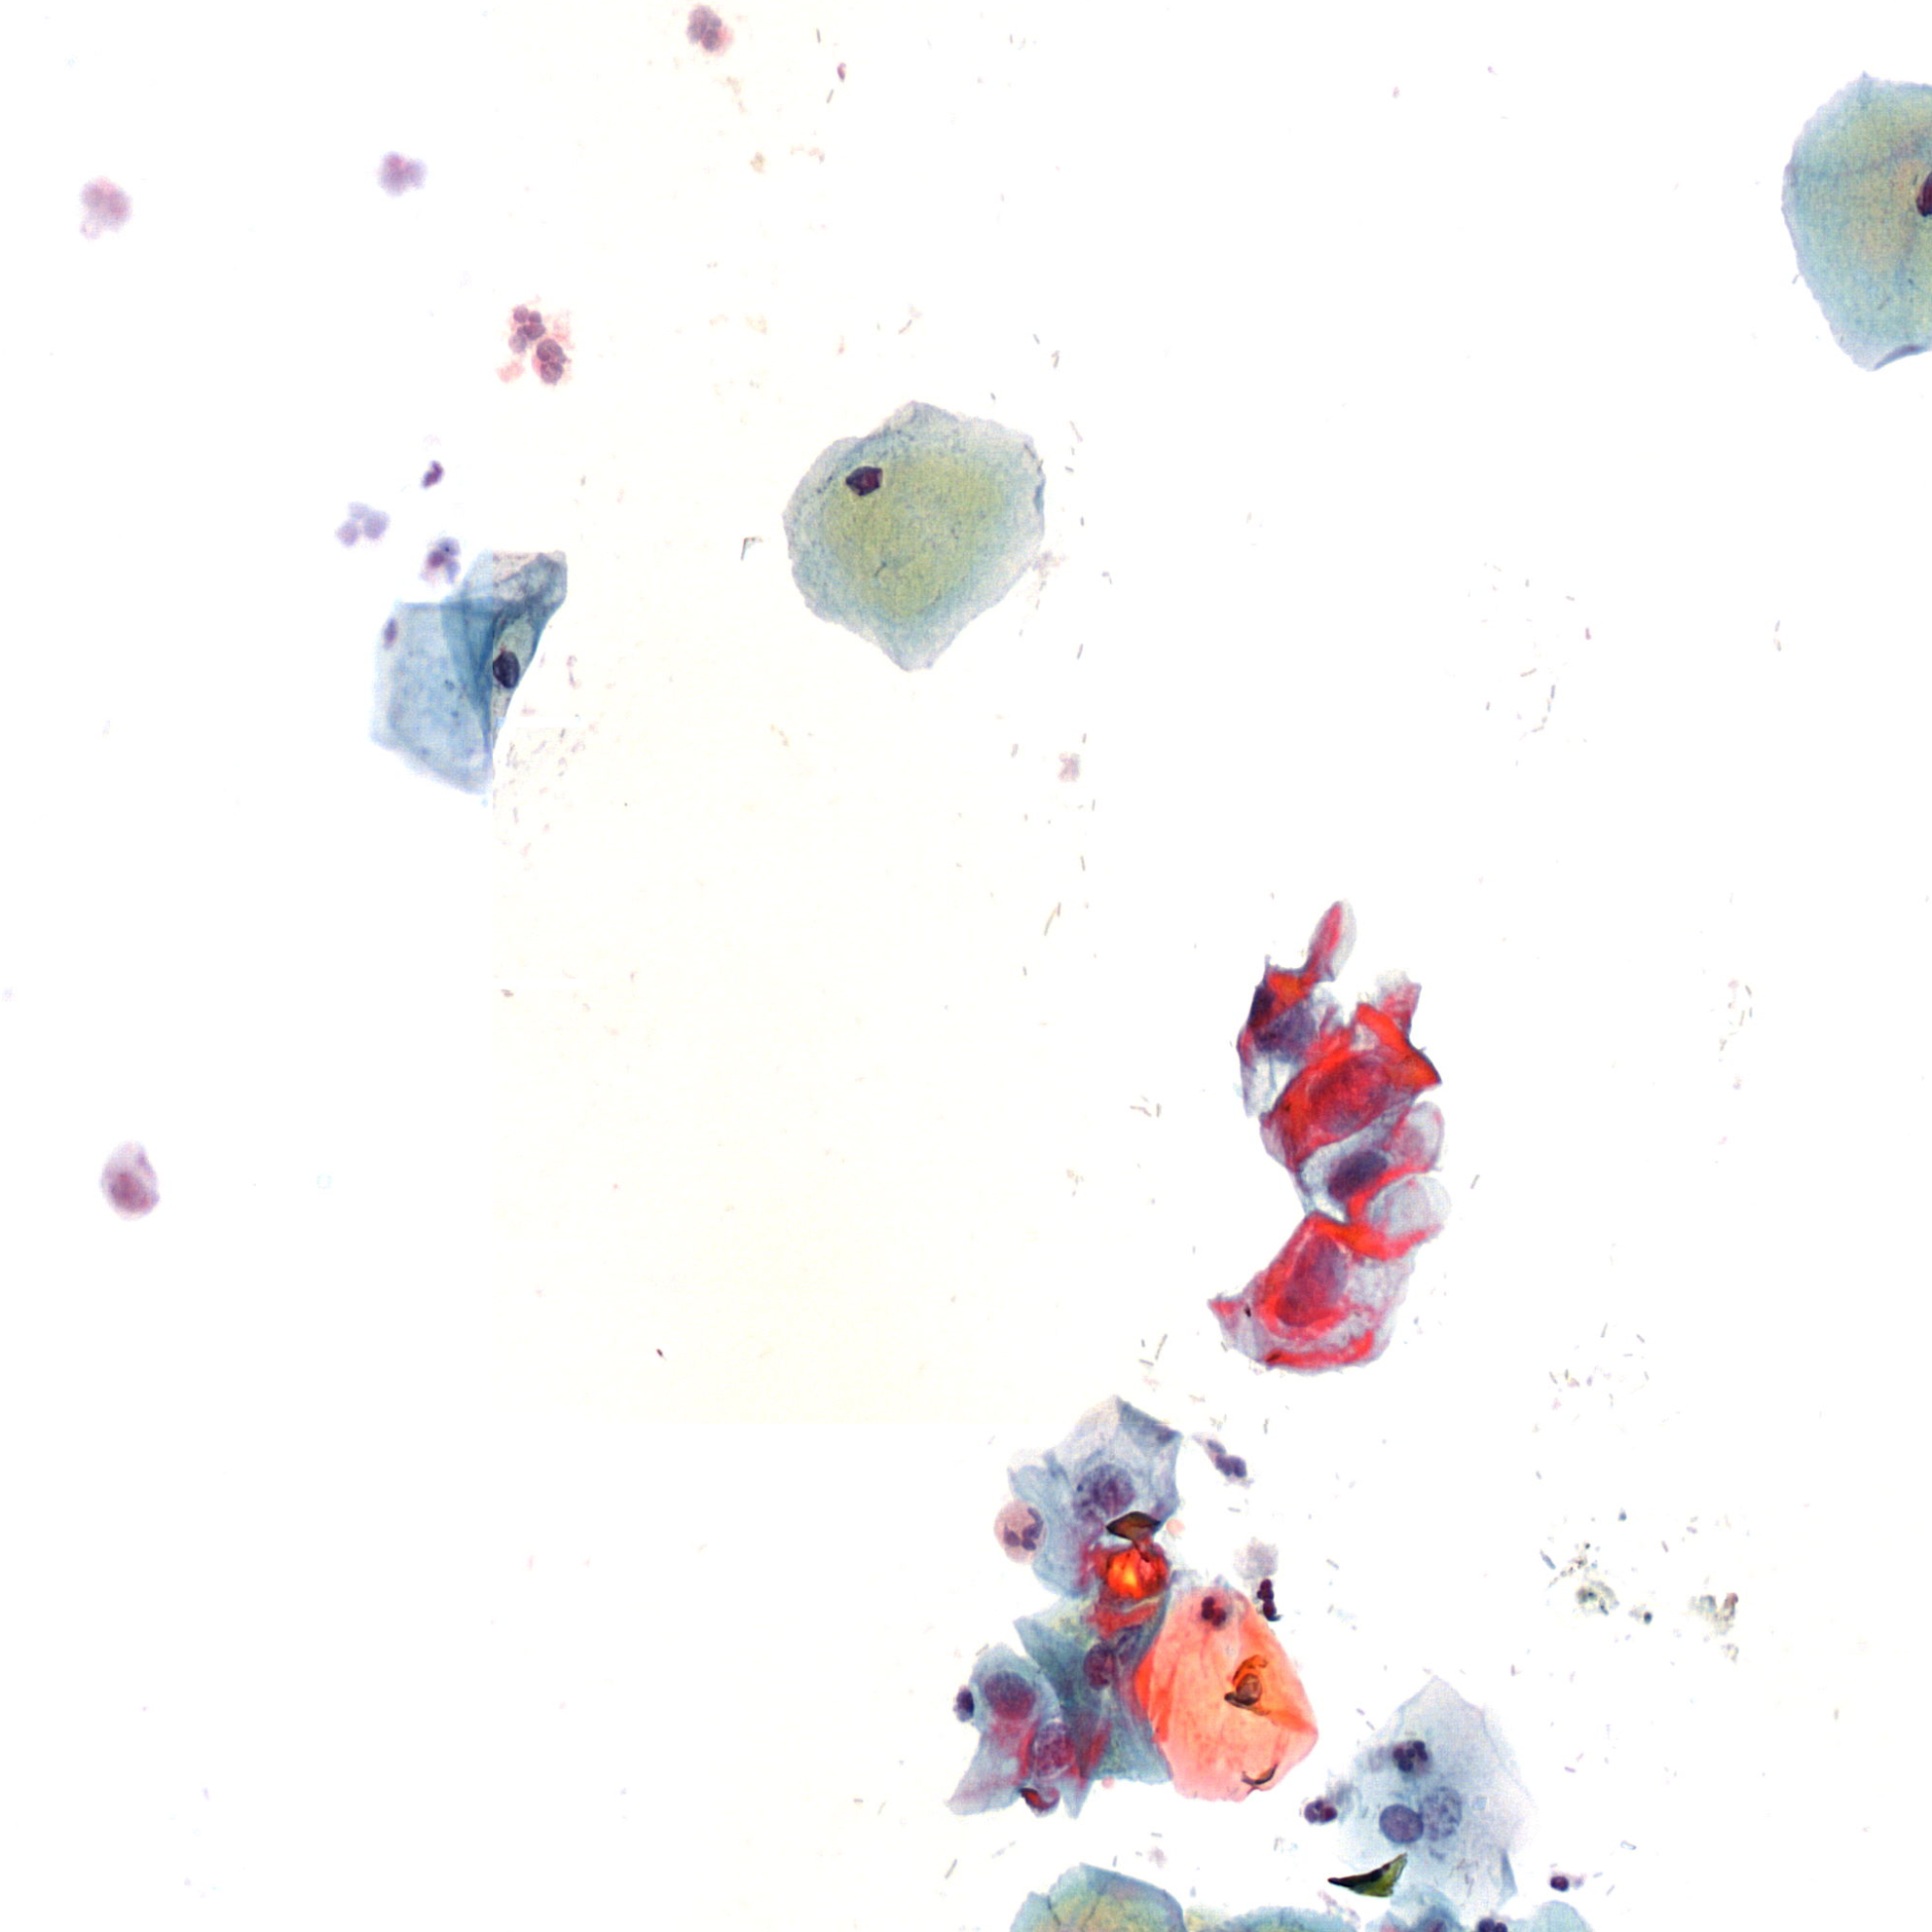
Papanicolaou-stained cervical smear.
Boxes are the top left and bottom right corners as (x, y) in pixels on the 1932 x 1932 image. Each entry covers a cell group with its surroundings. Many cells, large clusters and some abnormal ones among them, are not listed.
Abnormal cells (epithelial cell abnormality): (1176, 921), (1523, 1303); (1153, 1156), (1476, 1474)